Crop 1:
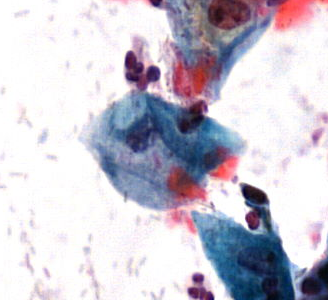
Conventional Pap smear, Papanicolaou stain, scanned with a 20x objective.
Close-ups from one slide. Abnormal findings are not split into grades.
Read as abnormal cells (epithelial cell abnormality).
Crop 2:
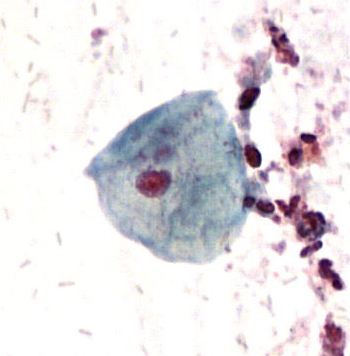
No epithelial abnormality (NILM).
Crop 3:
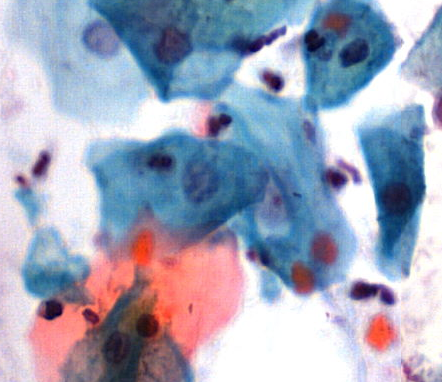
Read as no epithelial abnormality (NILM).
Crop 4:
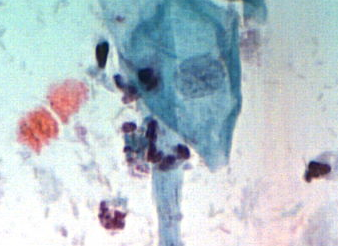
Read as no epithelial abnormality (NILM).
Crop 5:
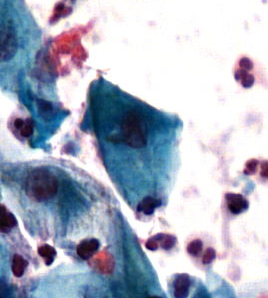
Read as no epithelial abnormality (NILM).
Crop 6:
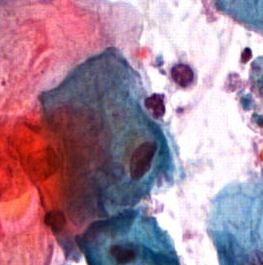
Seen here: abnormal cells (epithelial cell abnormality).
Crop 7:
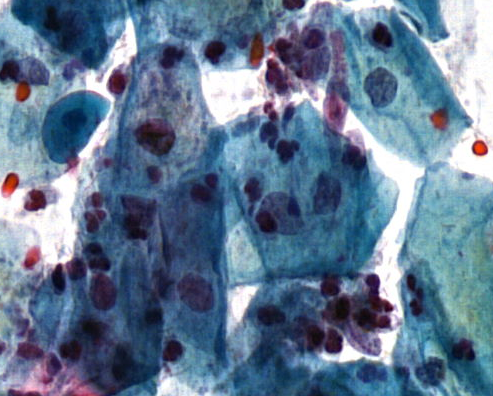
Seen here: abnormal cells (epithelial cell abnormality).
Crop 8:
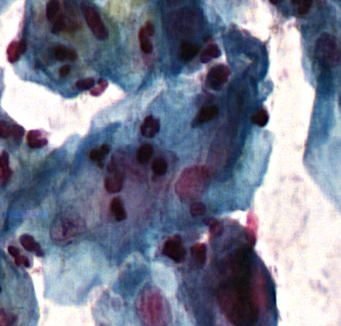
No epithelial abnormality (NILM).